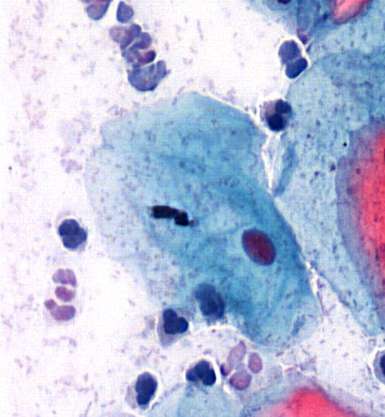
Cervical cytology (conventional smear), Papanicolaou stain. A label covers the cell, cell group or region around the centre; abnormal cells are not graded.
Read as normal cells (NILM).